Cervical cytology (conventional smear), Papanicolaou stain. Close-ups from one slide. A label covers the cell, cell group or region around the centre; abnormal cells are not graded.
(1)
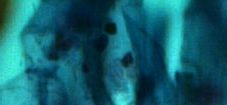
{"screening_result": "not interpretable"}
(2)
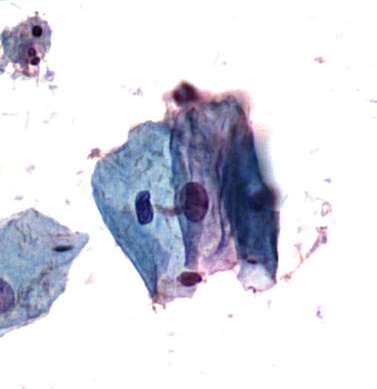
{"screening_result": "normal cells (NILM)"}